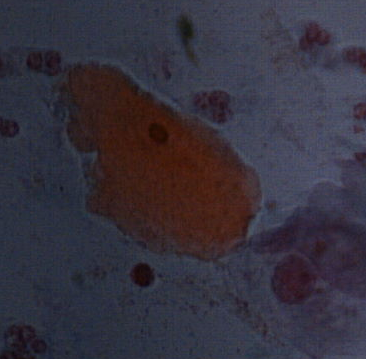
Digitized Pap smear, conventional preparation.
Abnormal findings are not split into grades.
Normal cells (NILM).